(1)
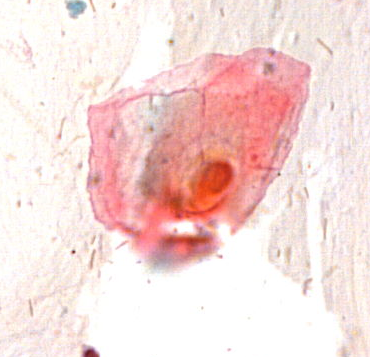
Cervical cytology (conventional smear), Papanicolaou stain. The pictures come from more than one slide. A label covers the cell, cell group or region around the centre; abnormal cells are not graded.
{"screening_result": "normal cells (NILM)"}
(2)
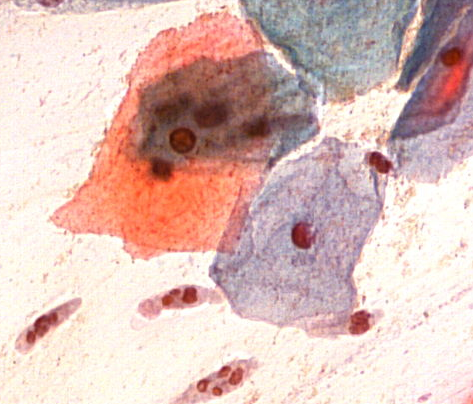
{"screening_result": "normal cells (NILM)"}
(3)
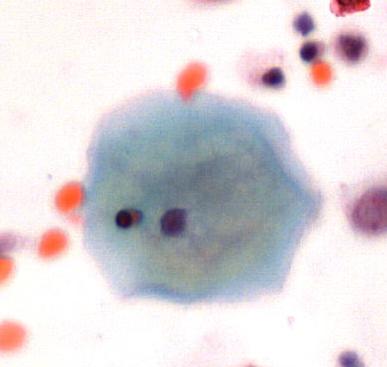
{"screening_result": "normal cells (NILM)"}